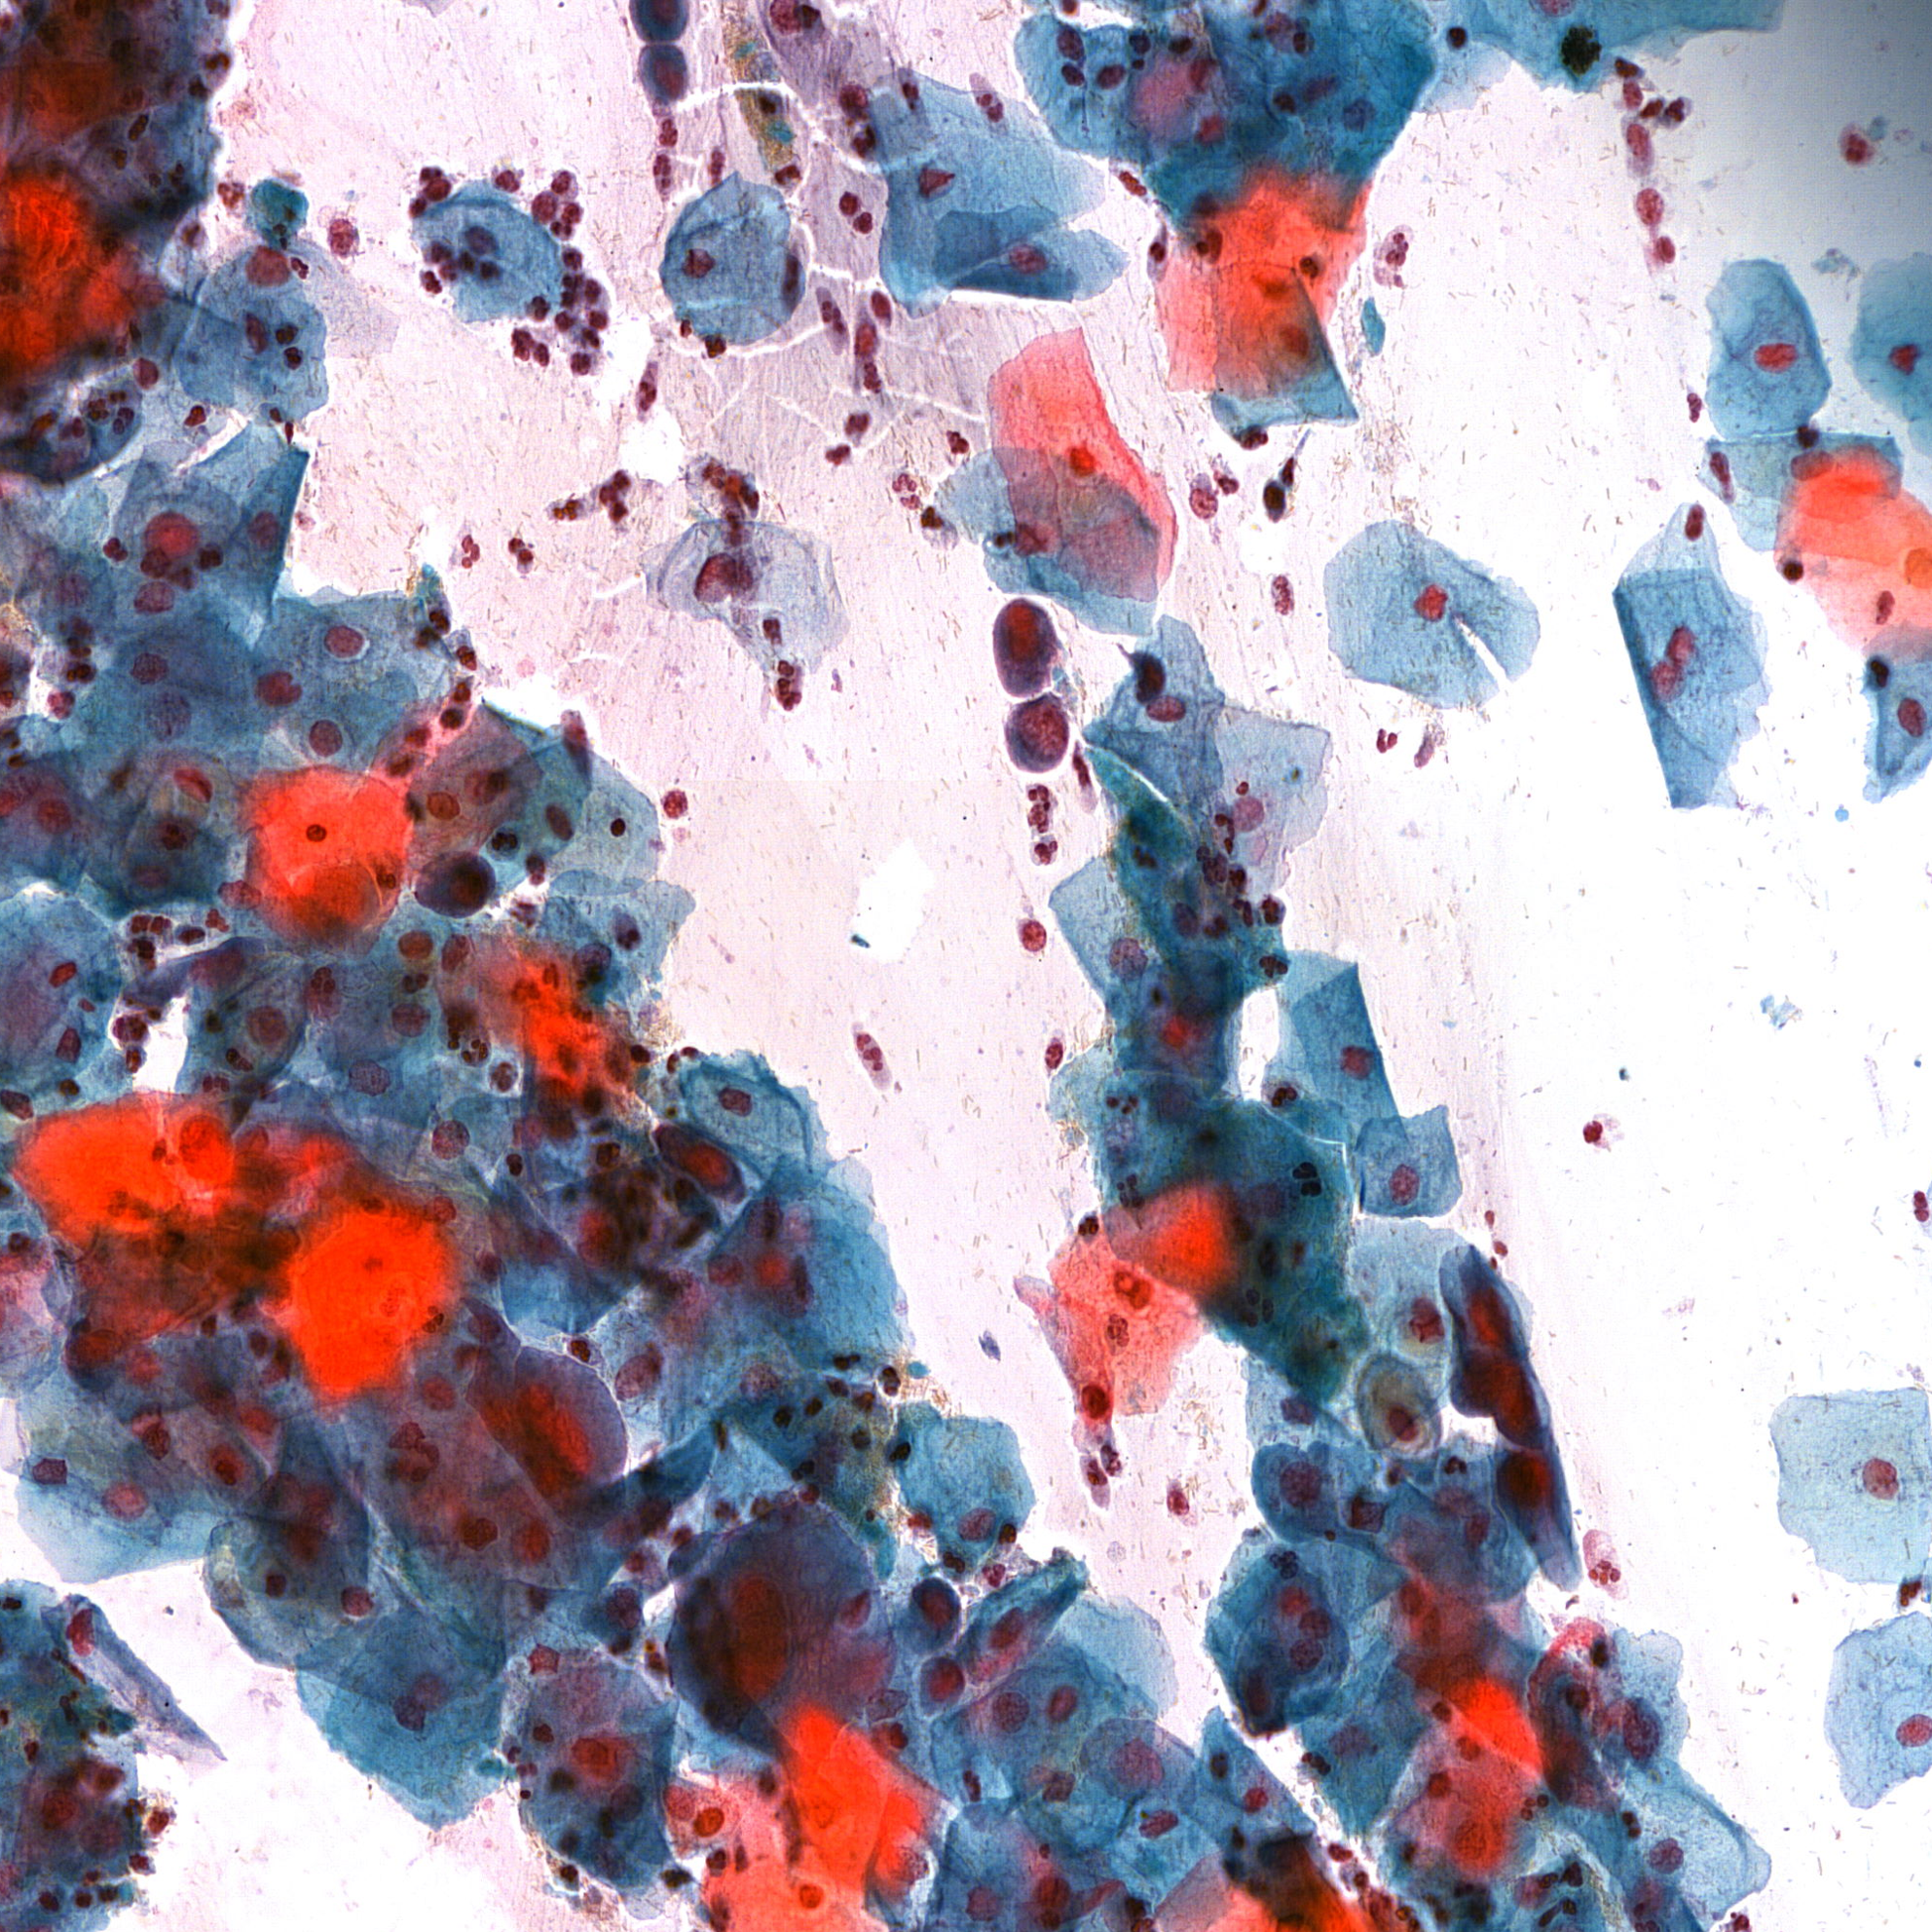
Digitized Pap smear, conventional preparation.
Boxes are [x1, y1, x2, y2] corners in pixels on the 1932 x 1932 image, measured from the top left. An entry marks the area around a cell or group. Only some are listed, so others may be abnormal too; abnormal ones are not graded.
Epithelial cell abnormality: [471, 1323, 700, 1569]
No epithelial abnormality (NILM): [505, 92, 892, 444]; [1762, 138, 1932, 493]; [1522, 456, 1853, 896]; [0, 1346, 249, 1669]; [1739, 1530, 1932, 1892]; [611, 1617, 1029, 1932]